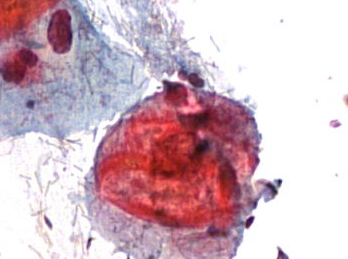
Papanicolaou-stained cervical smear.
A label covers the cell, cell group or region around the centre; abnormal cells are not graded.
Classified as epithelial cell abnormality.